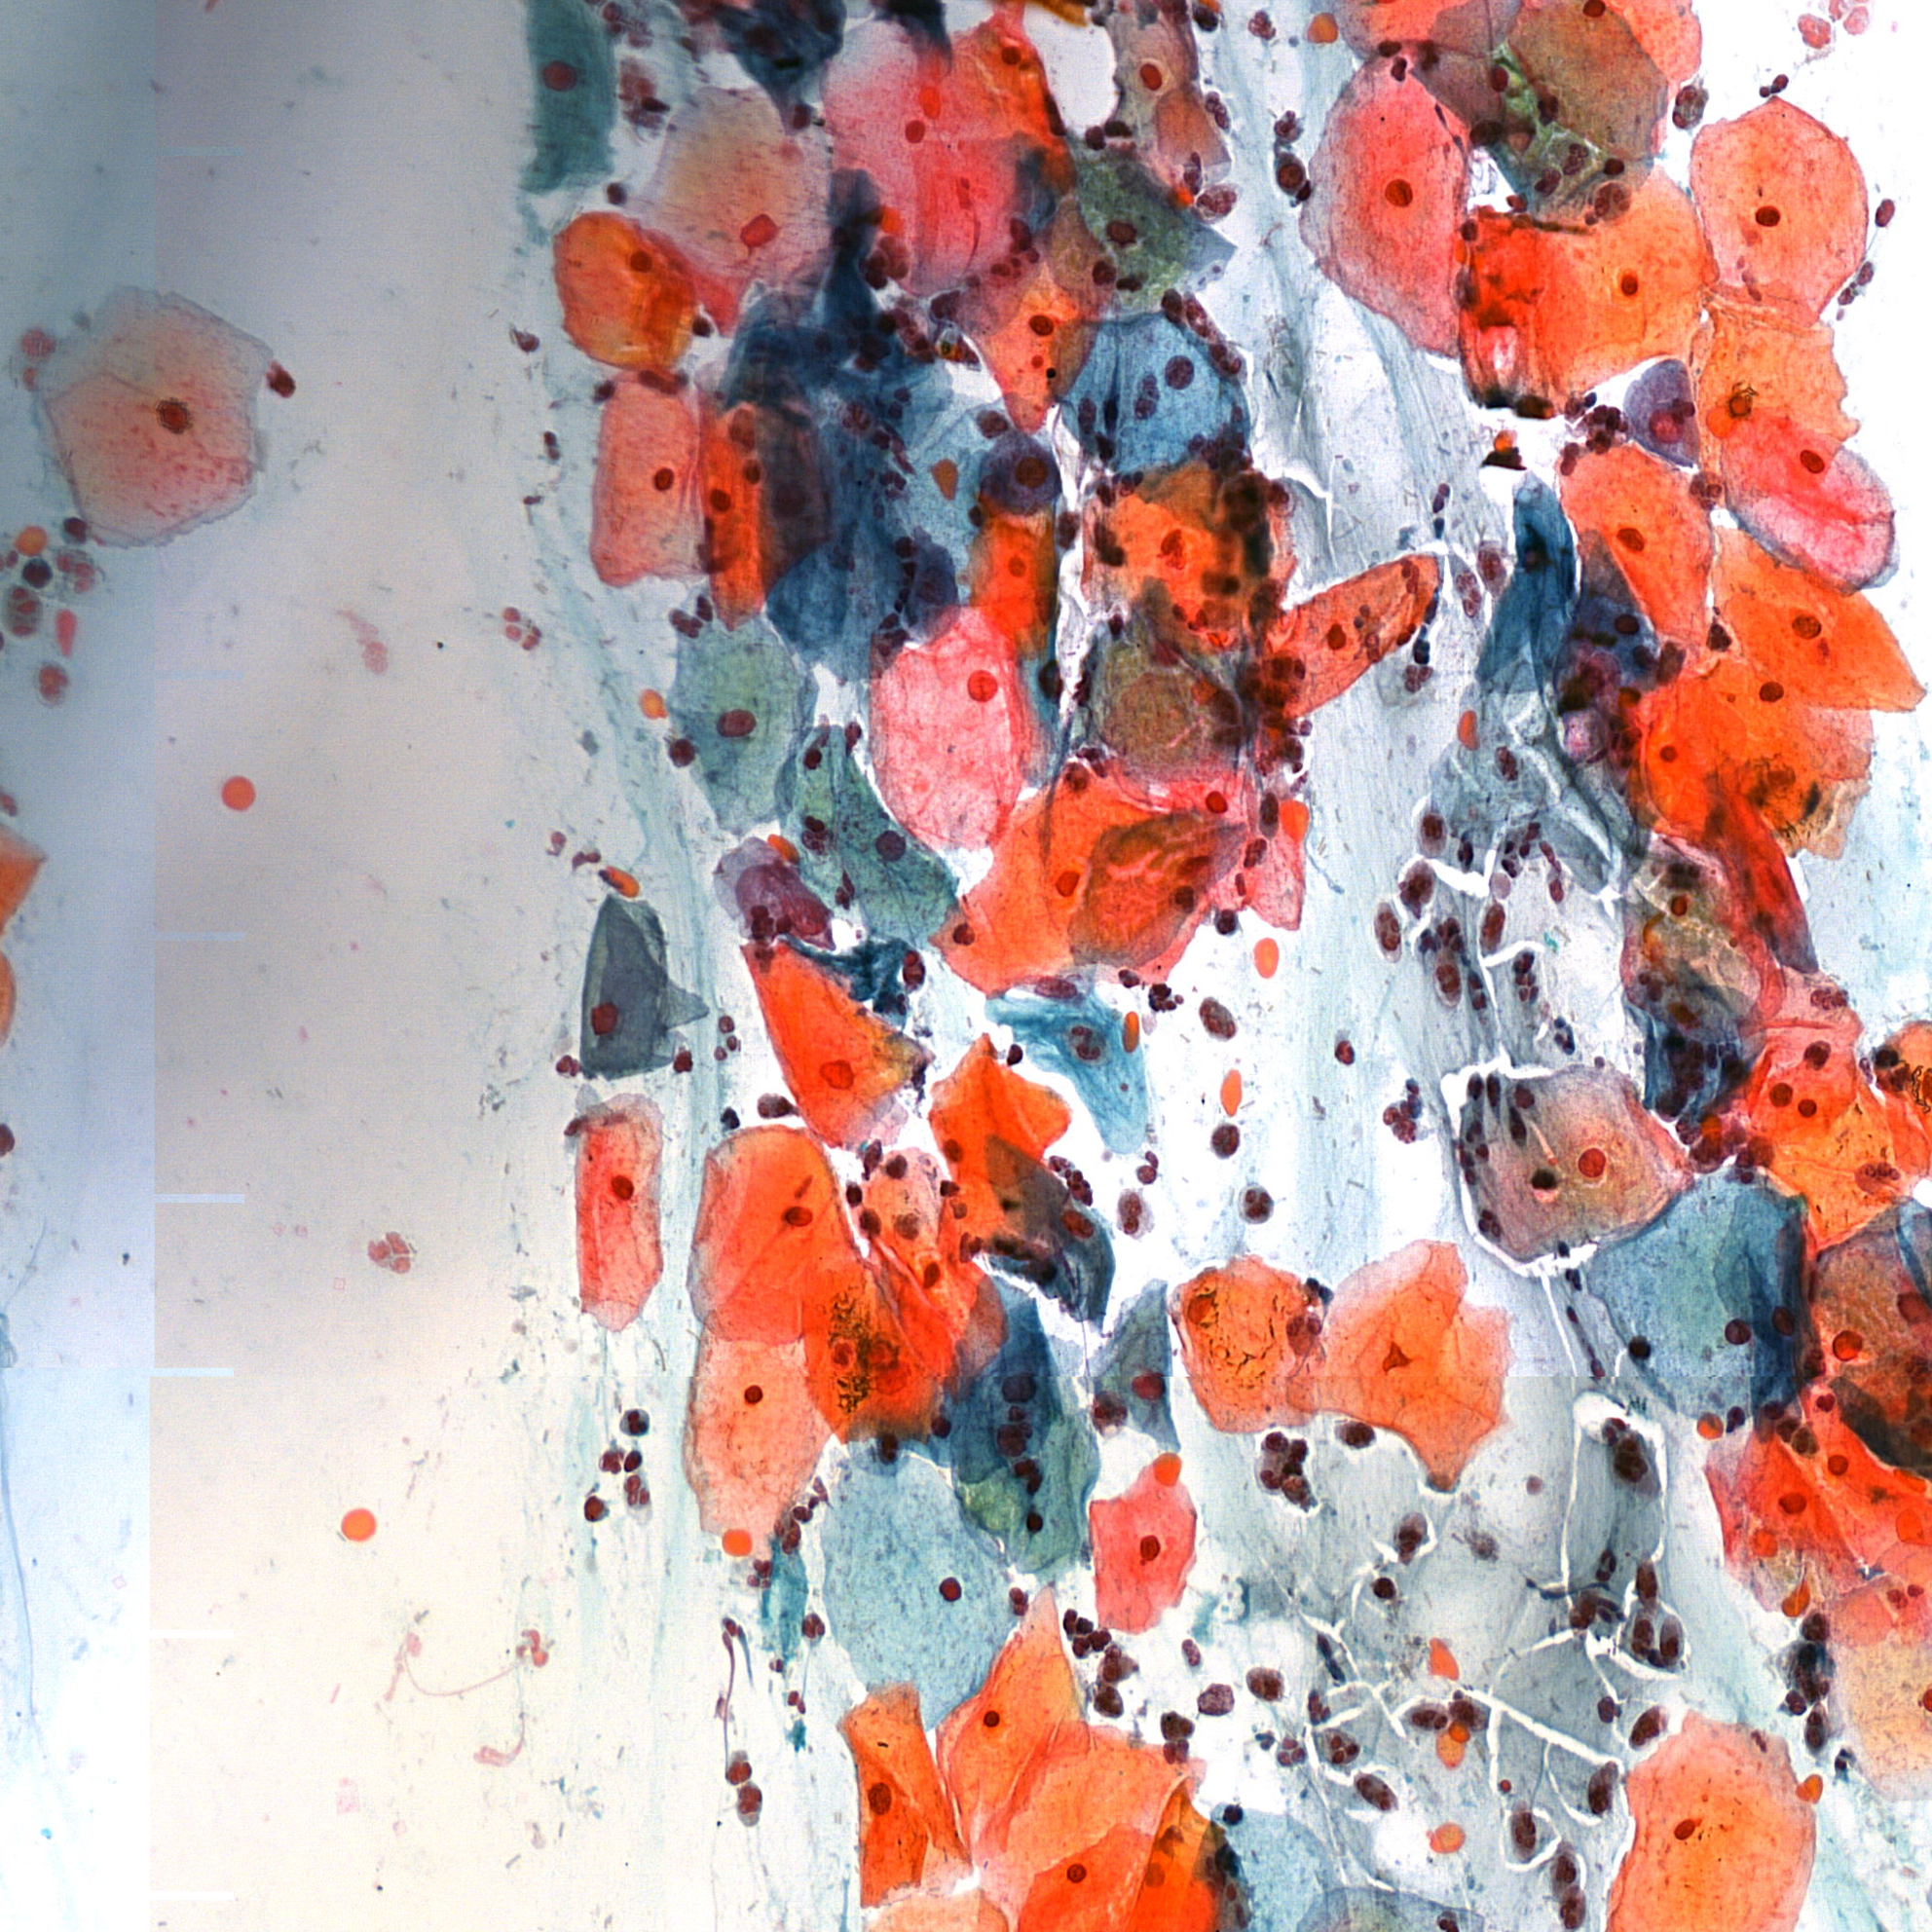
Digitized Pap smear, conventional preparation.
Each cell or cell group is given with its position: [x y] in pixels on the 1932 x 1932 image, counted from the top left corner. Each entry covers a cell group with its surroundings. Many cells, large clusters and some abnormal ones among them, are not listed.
1. Normal cells (NILM): [1550 155]
2. Normal cells (NILM): [637 988]
3. Normal cells (NILM): [1080 1062]
4. Normal cells (NILM): [1050 1235]
5. Normal cells (NILM): [963 1505]